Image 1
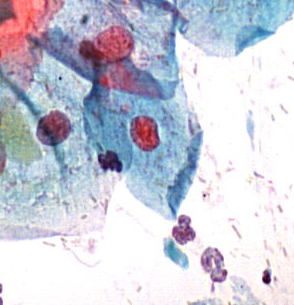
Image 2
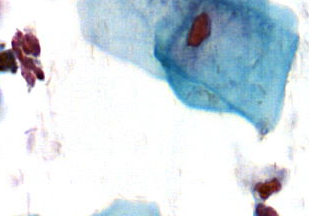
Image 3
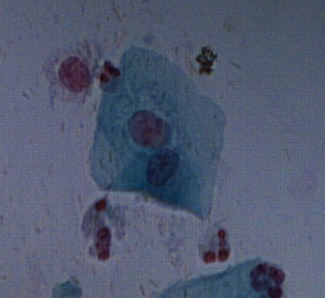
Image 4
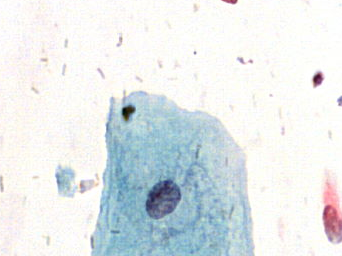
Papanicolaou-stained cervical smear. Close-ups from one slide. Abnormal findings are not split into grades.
{"image_1": "normal cells (NILM)", "image_2": "normal cells (NILM)", "image_3": "normal cells (NILM)", "image_4": "normal cells (NILM)"}